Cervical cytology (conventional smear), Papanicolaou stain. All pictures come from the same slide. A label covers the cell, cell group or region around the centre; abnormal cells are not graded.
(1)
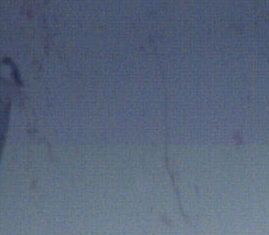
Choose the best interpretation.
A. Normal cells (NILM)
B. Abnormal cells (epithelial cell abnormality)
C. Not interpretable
C. Not interpretable
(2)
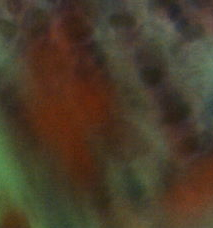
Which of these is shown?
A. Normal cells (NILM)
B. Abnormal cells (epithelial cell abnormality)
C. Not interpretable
C. Not interpretable